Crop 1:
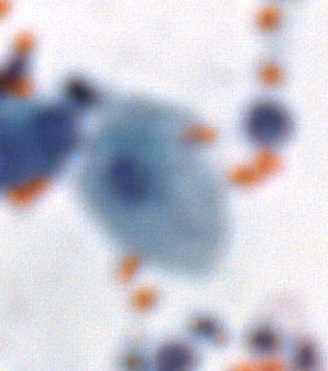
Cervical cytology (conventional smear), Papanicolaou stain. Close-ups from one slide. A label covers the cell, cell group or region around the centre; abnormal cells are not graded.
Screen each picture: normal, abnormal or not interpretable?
Read as unsuitable for assessment.
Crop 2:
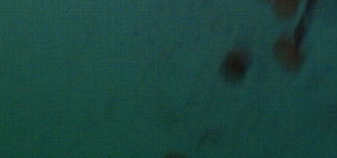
Unsuitable for assessment.
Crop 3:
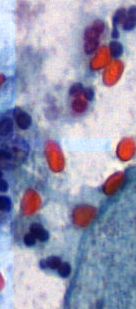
Read as unsuitable for assessment.
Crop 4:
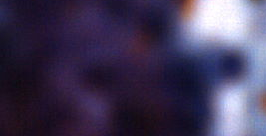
Classified as unsuitable for assessment.
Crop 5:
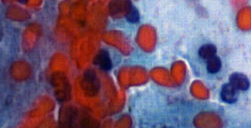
Classified as unsuitable for assessment.
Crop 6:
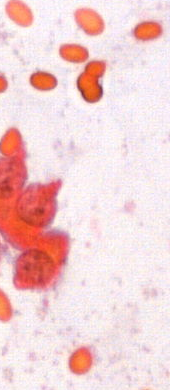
Interpretation: unsuitable for assessment.
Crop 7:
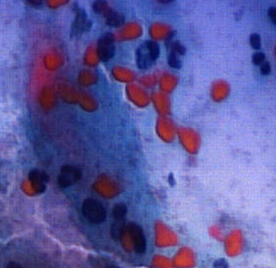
Read as unsuitable for assessment.
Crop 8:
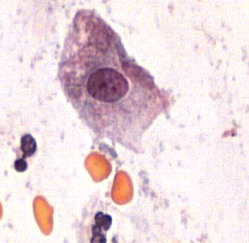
Classified as abnormal epithelial cells.